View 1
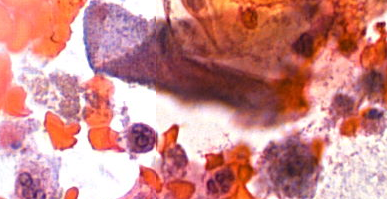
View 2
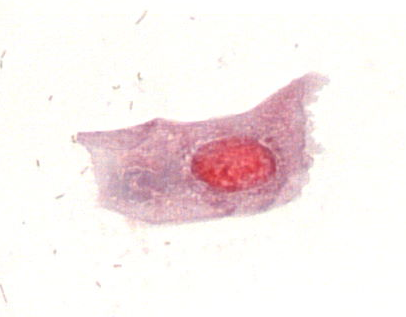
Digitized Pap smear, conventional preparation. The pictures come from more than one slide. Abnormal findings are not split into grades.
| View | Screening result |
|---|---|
| 1 | not suitable for evaluation |
| 2 | abnormal cells (epithelial cell abnormality) |